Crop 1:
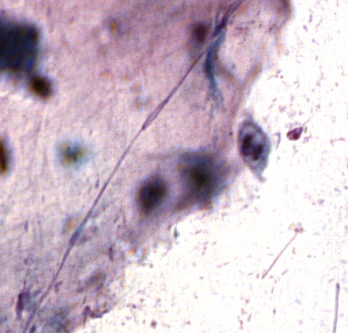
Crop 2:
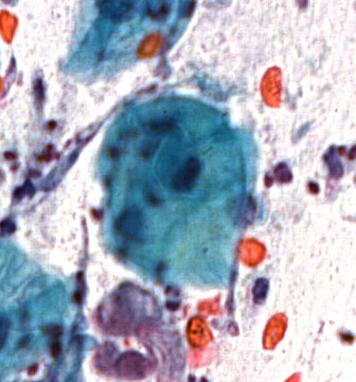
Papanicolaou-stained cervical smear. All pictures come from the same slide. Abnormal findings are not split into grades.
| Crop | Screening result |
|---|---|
| 1 | not interpretable |
| 2 | not interpretable |